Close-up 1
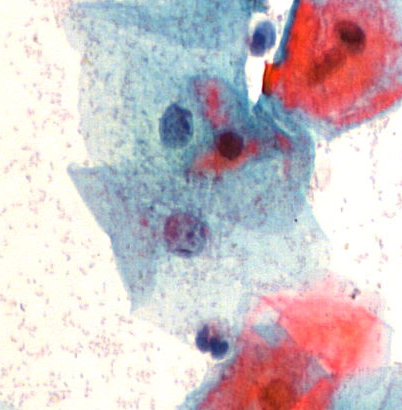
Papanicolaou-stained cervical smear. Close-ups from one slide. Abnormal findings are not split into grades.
Classified as normal cells (NILM).
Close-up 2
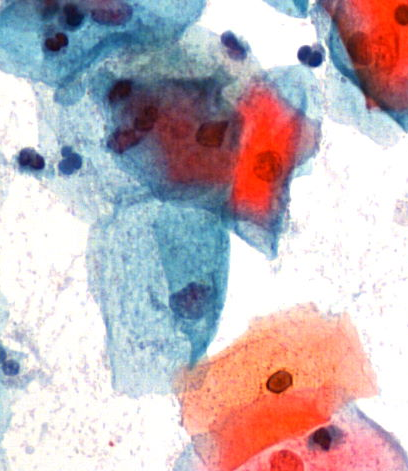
Classified as normal cells (NILM).
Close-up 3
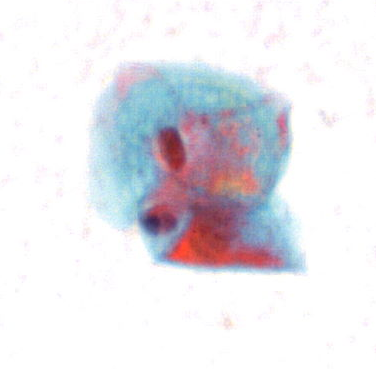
Normal cells (NILM).
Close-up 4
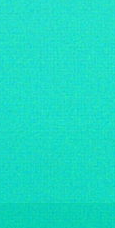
Read as abnormal epithelial cells.